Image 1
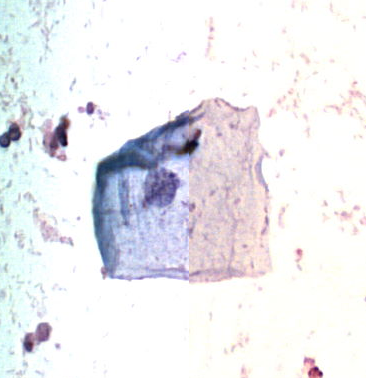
Papanicolaou-stained cervical smear.
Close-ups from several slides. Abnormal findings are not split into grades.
Screening result: normal, NILM
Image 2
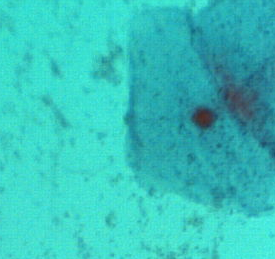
Screening result: normal, NILM
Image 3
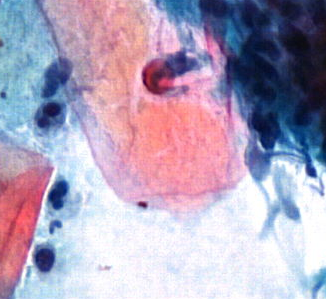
Screening result: unsuitable for assessment
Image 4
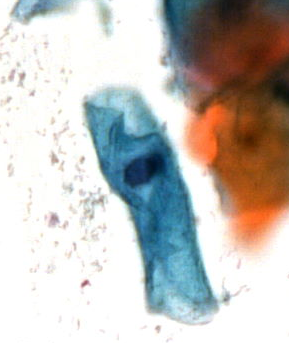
Screening result: normal, NILM